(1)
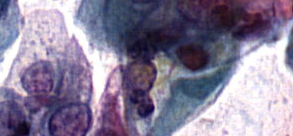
Cervical cytology (conventional smear), Papanicolaou stain.
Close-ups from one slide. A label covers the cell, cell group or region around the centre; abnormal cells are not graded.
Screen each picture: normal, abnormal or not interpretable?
Read as abnormal cells (epithelial cell abnormality).
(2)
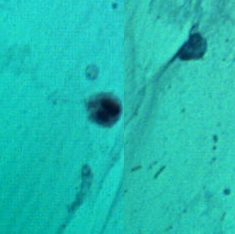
Interpretation: unsuitable for assessment.
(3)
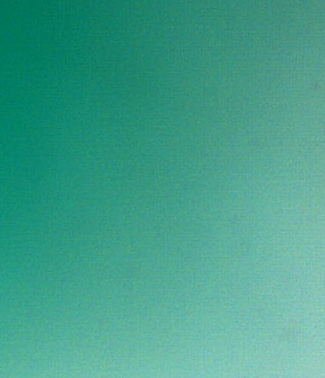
Unsuitable for assessment.
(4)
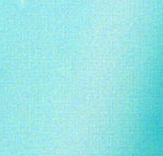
Interpretation: unsuitable for assessment.